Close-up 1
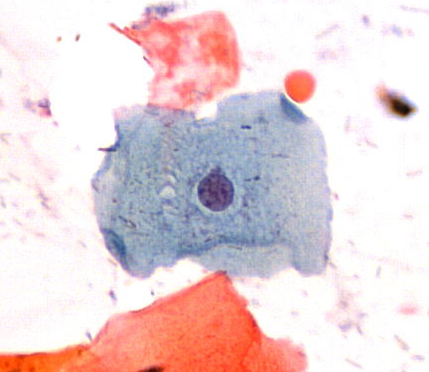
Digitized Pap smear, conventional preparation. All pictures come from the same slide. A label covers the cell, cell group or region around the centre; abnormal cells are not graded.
Read as normal, NILM.
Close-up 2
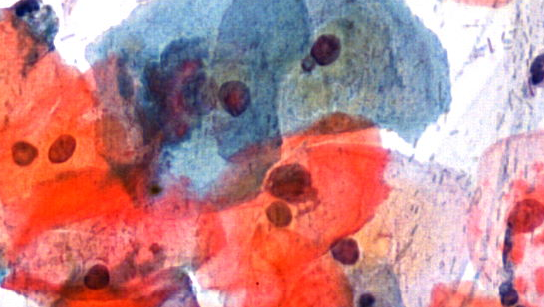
Seen here: normal, NILM.
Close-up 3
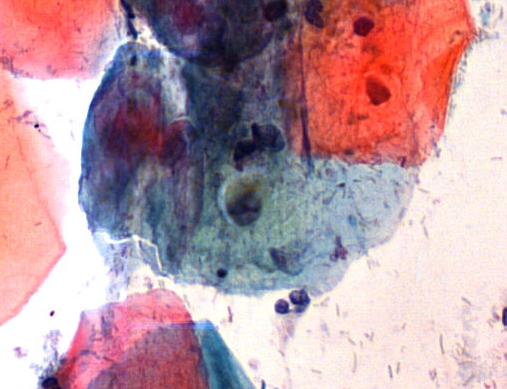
Not interpretable.
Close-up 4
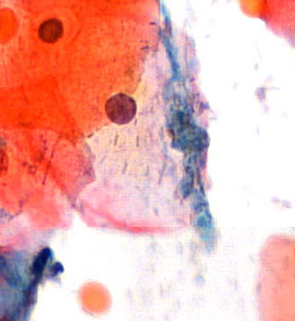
Normal, NILM.
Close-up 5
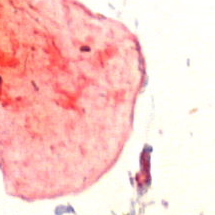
Read as not interpretable.